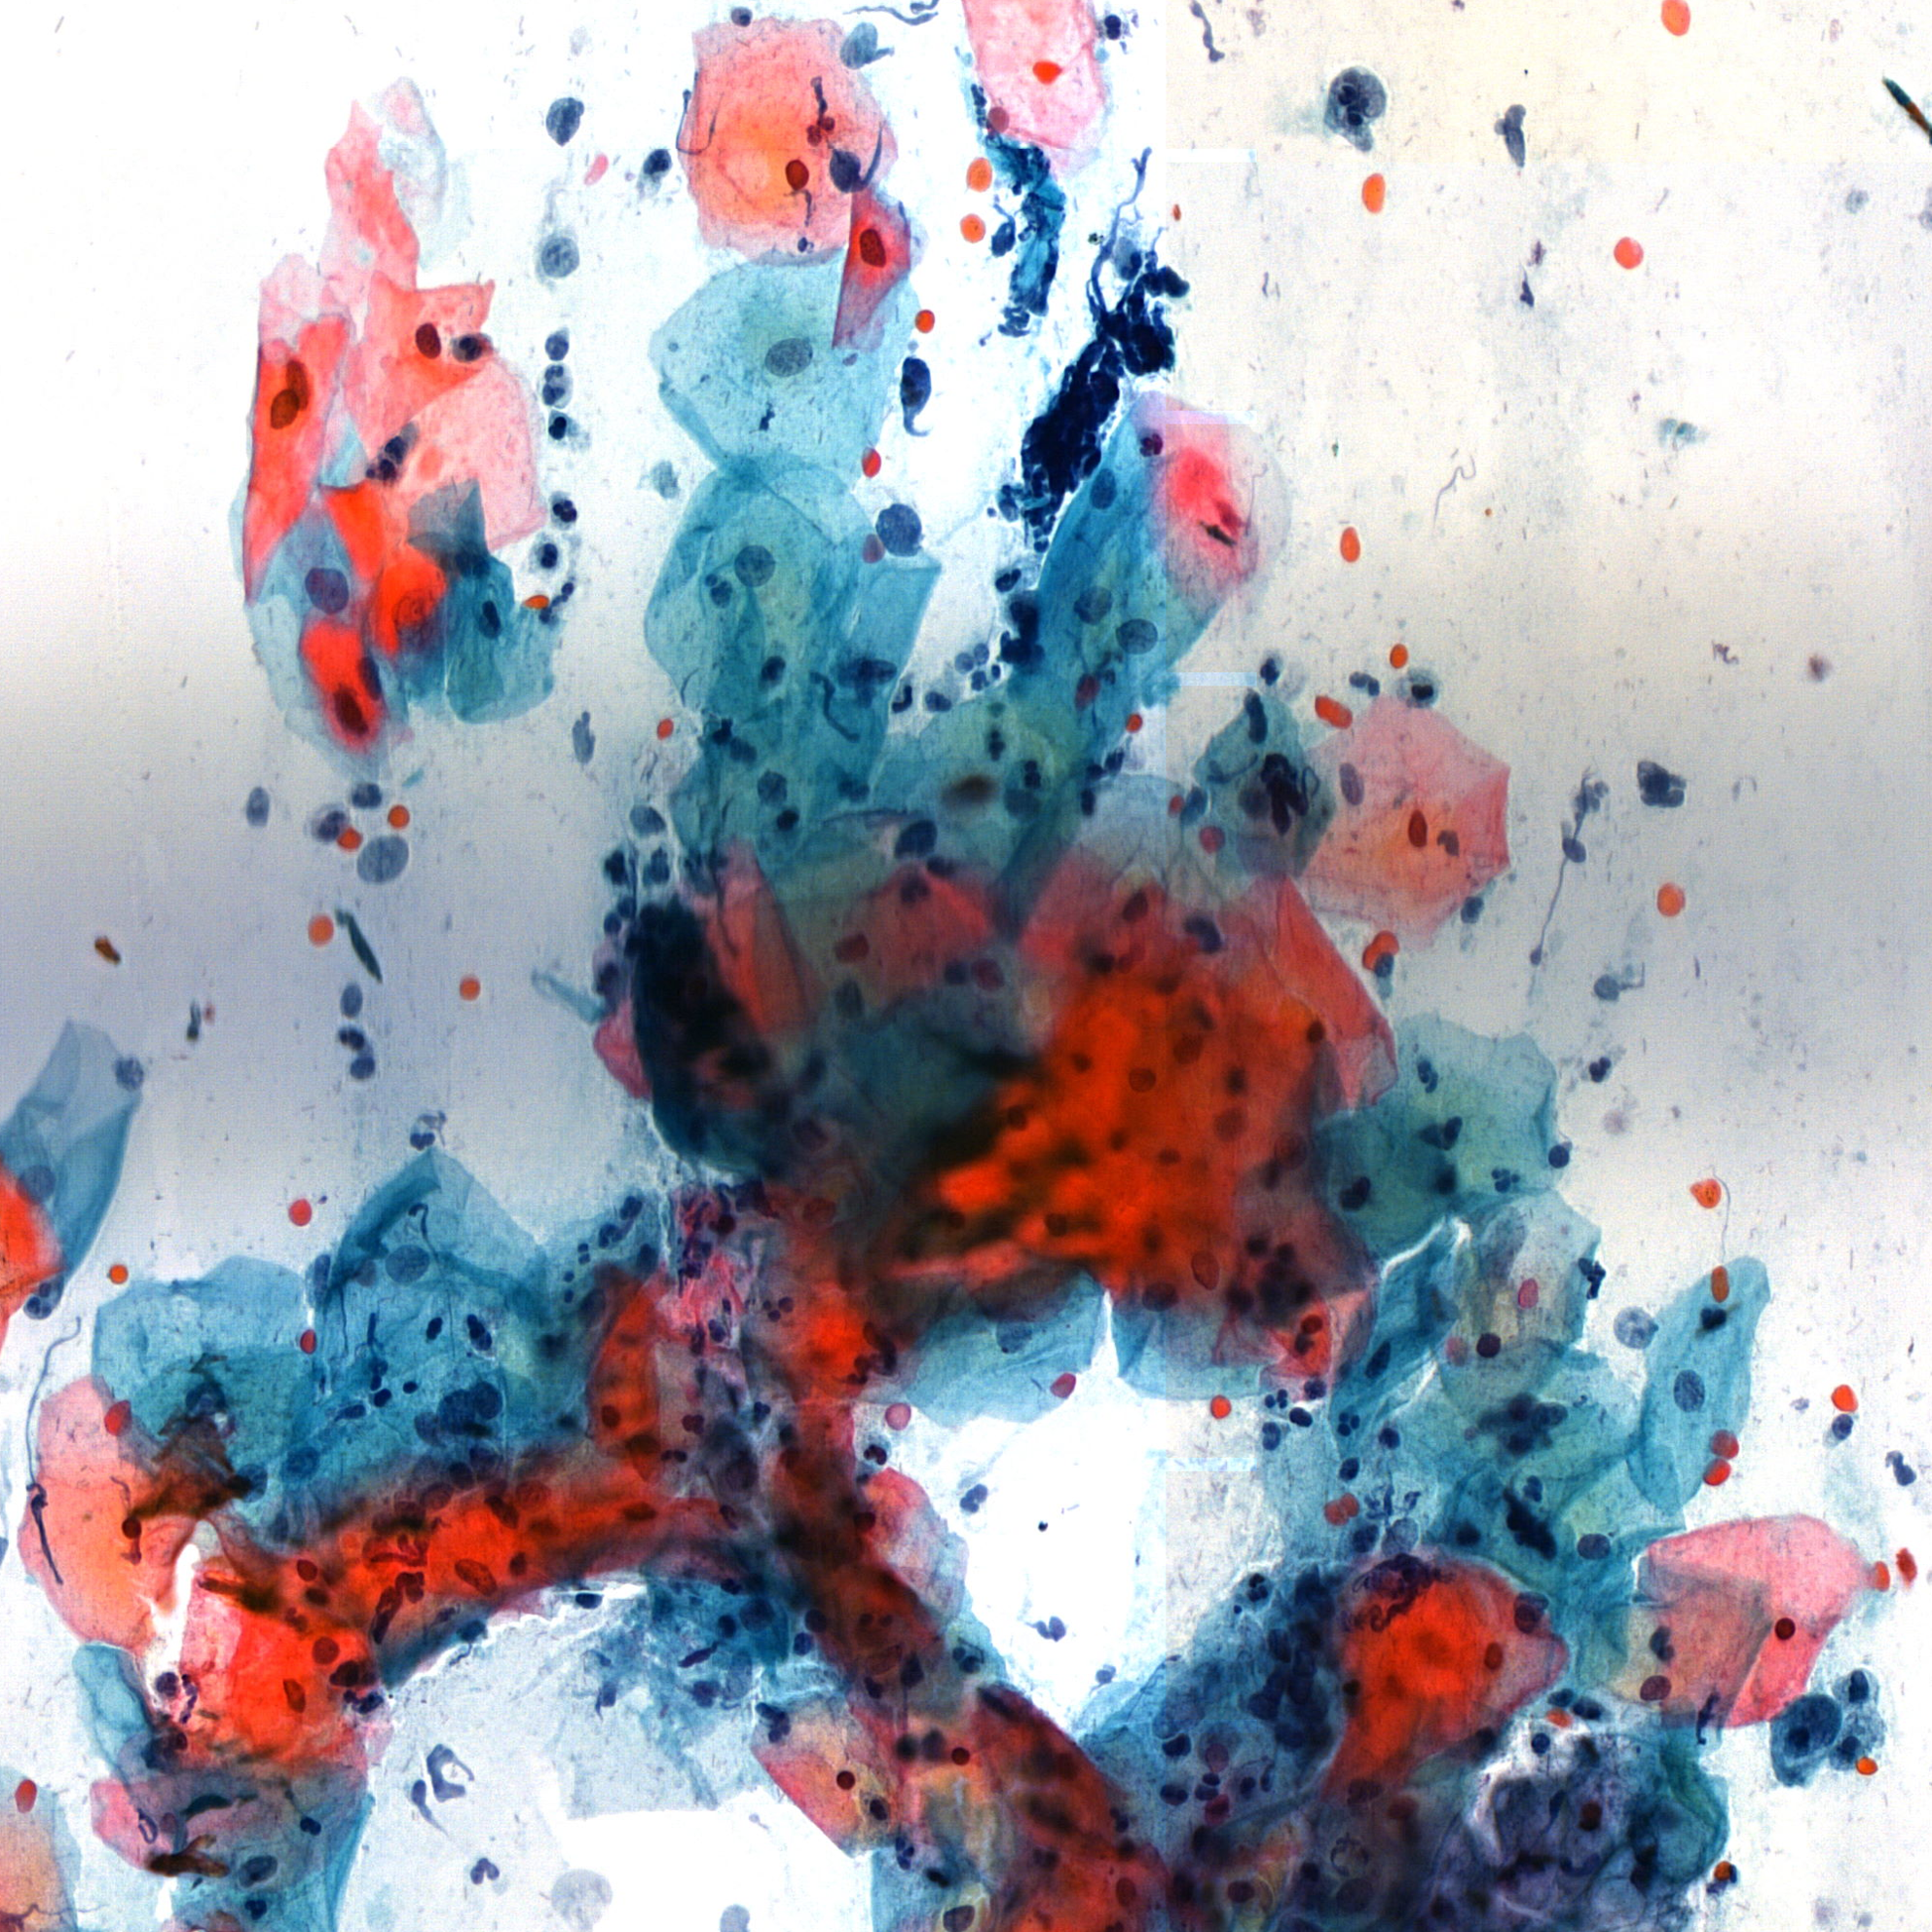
Papanicolaou-stained cervical smear.
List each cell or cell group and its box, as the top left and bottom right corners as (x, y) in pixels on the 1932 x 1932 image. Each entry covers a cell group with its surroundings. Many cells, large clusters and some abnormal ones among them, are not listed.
Negative for intraepithelial lesion or malignancy (NILM): (1328, 960), (1689, 1474)
Unsuitable for assessment: (0, 1683), (162, 1932)